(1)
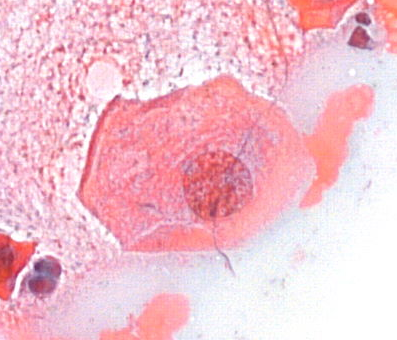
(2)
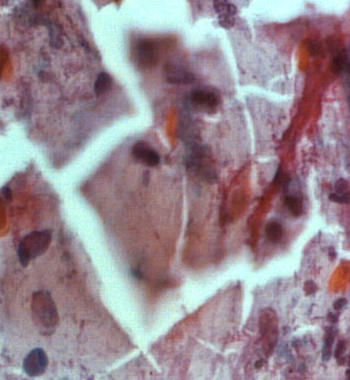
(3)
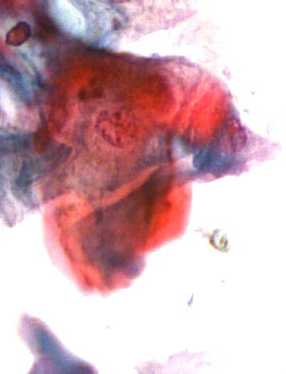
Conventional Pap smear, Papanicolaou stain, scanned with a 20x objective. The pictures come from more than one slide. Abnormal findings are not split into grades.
{"image_1": "abnormal cells (epithelial cell abnormality)", "image_2": "not interpretable", "image_3": "abnormal cells (epithelial cell abnormality)"}